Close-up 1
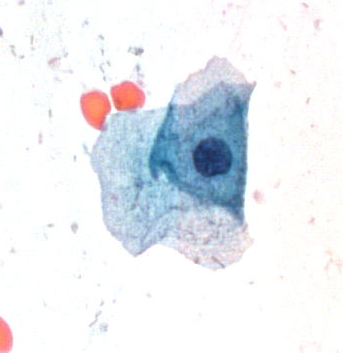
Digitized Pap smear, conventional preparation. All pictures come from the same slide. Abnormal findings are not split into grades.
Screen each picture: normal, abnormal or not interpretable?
Interpretation: normal, NILM.
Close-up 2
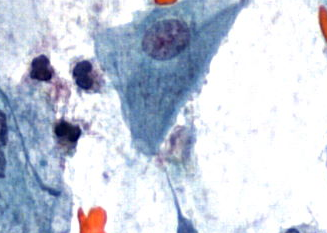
Normal, NILM.
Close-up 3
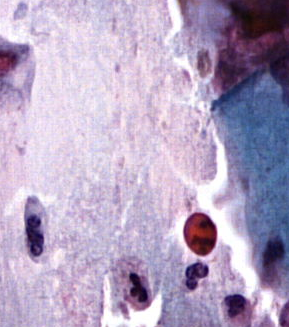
Interpretation: normal, NILM.
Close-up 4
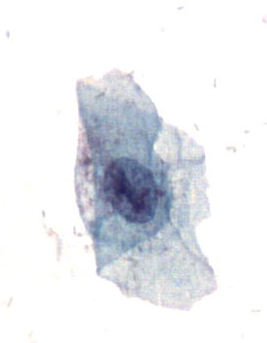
Interpretation: abnormal epithelial cells.